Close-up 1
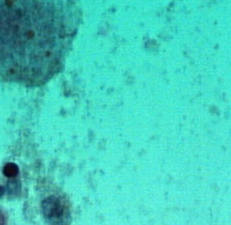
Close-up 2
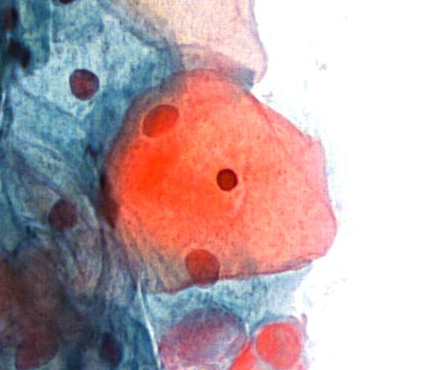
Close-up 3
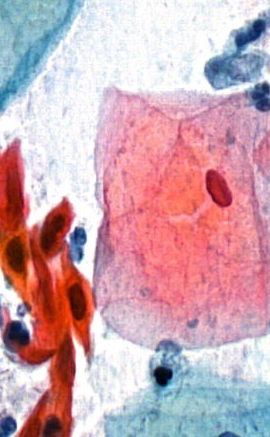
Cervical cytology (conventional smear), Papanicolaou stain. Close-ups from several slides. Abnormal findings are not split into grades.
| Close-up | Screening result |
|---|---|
| 1 | unsuitable for assessment |
| 2 | negative for intraepithelial lesion or malignancy (NILM) |
| 3 | negative for intraepithelial lesion or malignancy (NILM) |